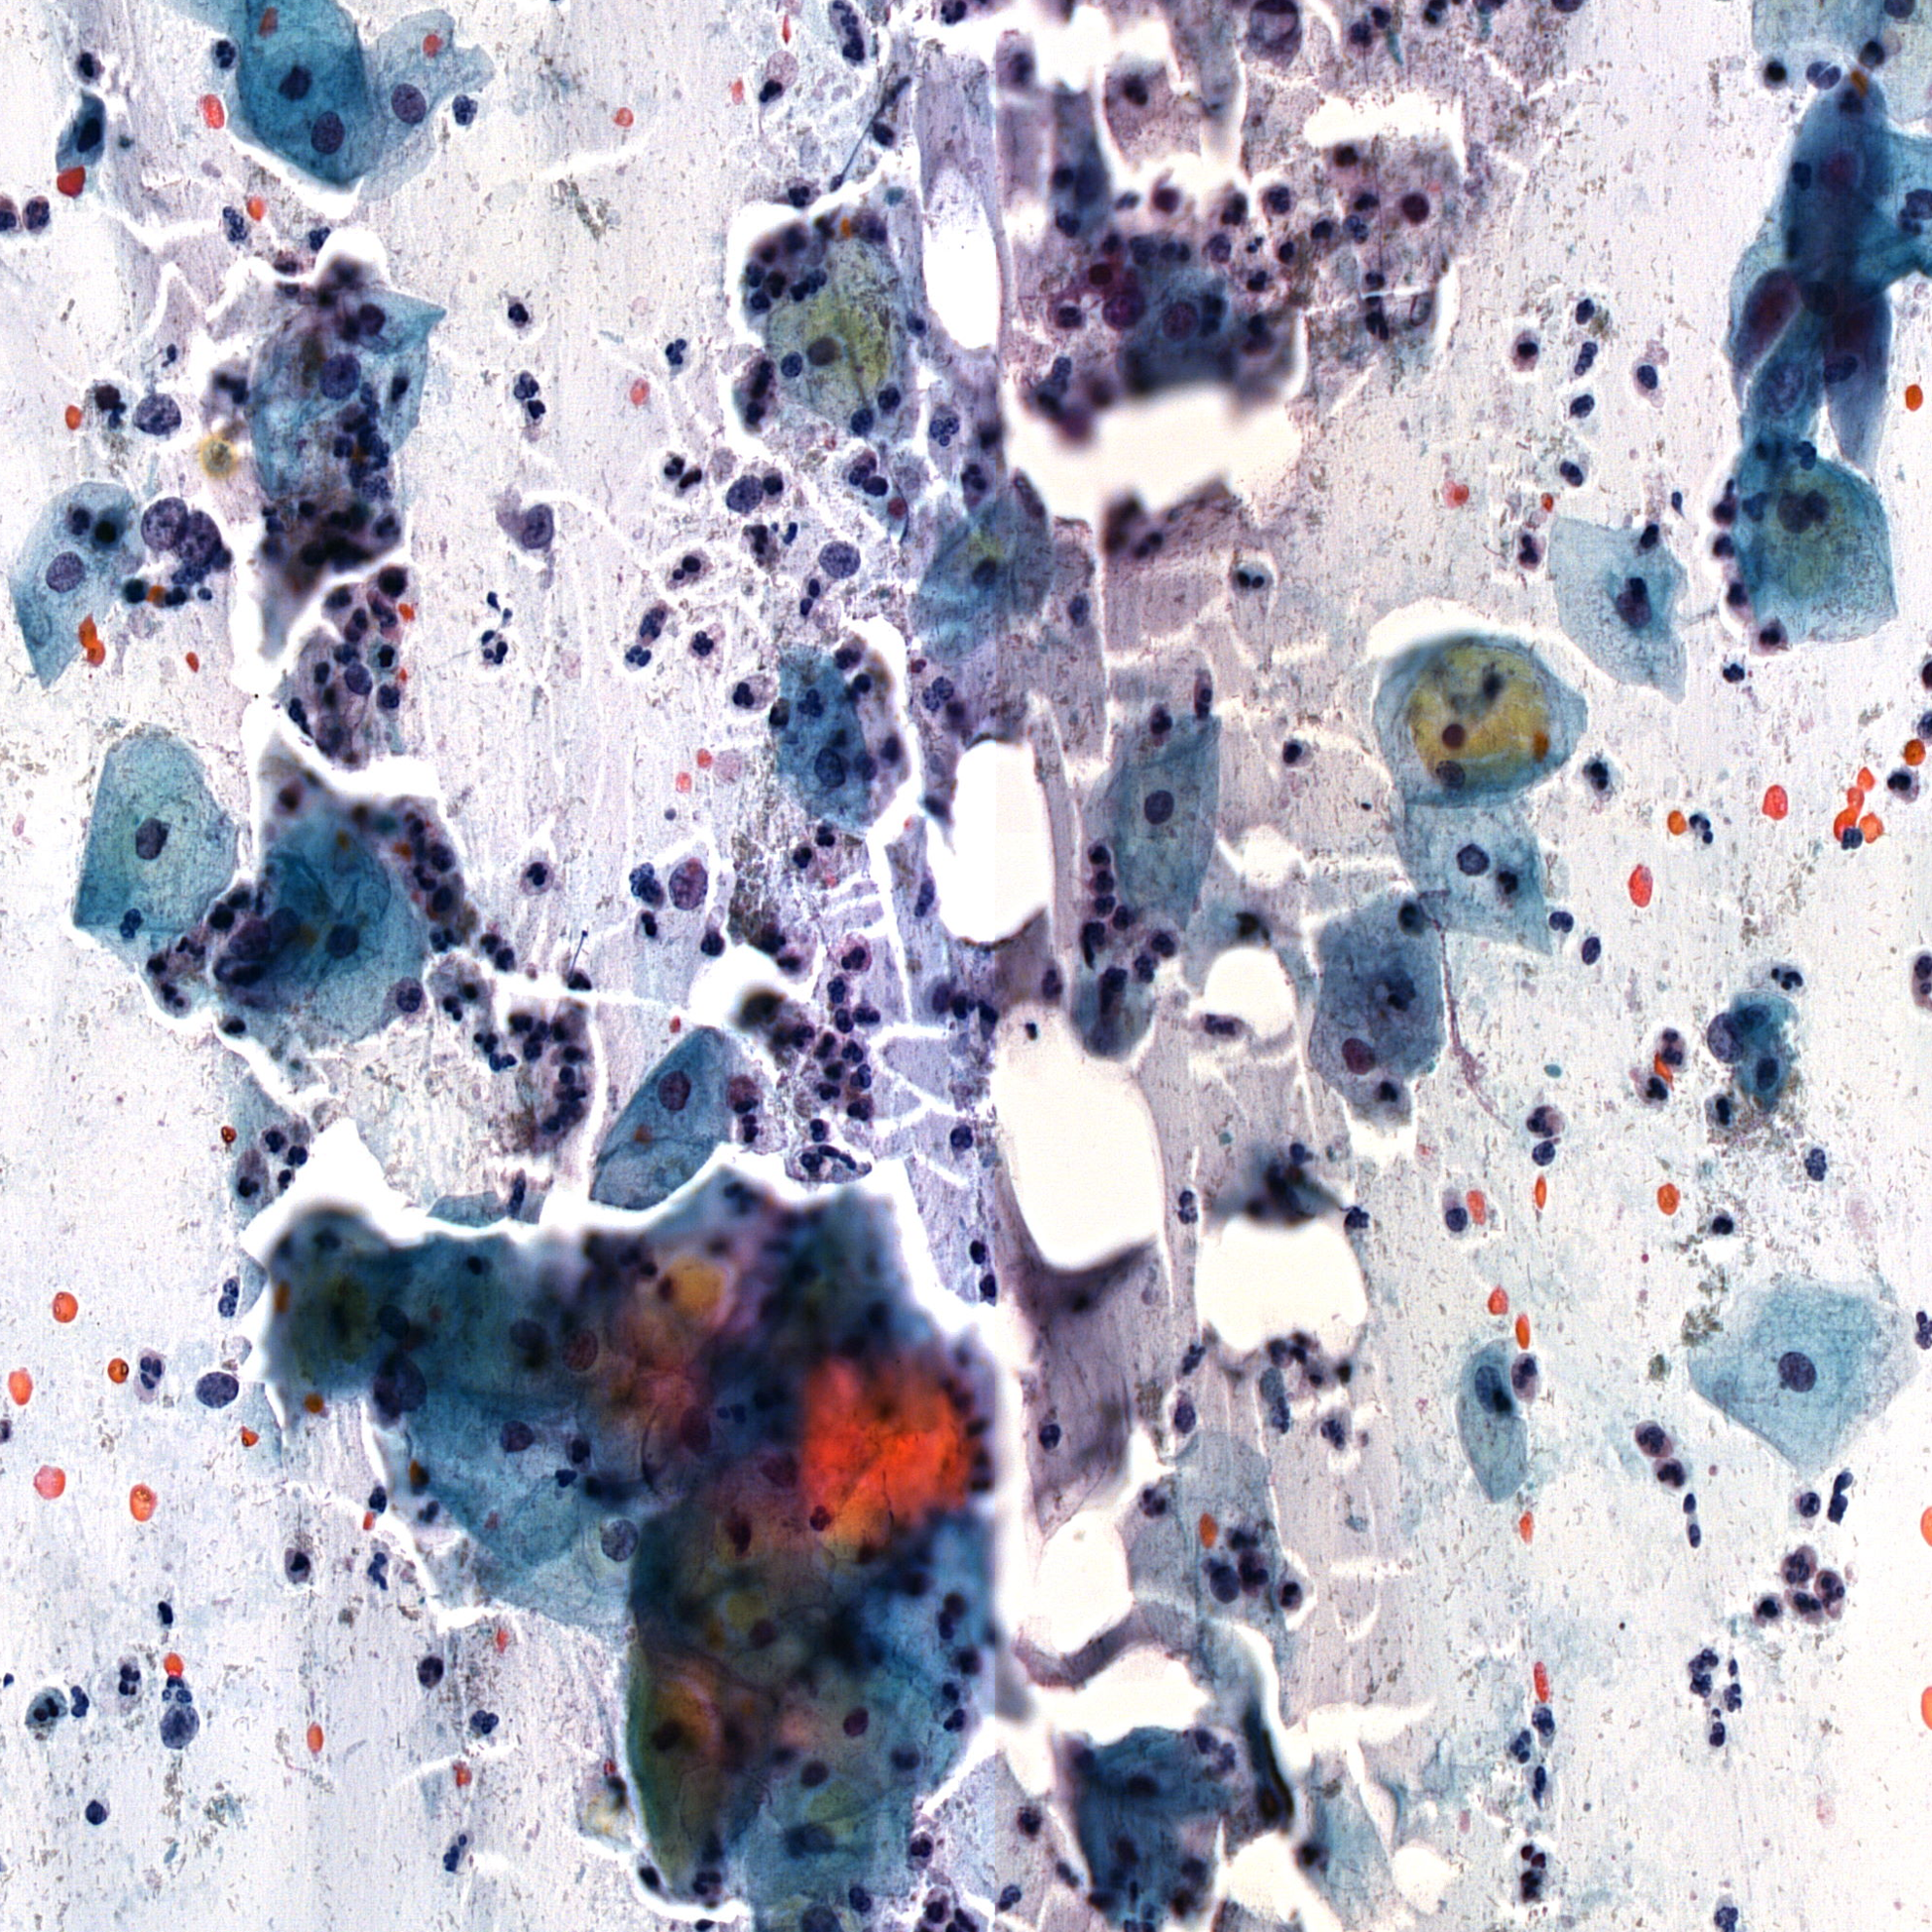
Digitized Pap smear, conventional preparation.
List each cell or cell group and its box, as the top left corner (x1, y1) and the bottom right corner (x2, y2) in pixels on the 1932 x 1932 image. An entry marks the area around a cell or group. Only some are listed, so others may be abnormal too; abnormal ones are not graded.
1. Abnormal epithelial cells: x1=97, y1=0, x2=548, y2=273
2. Abnormal epithelial cells: x1=1634, y1=7, x2=1932, y2=537